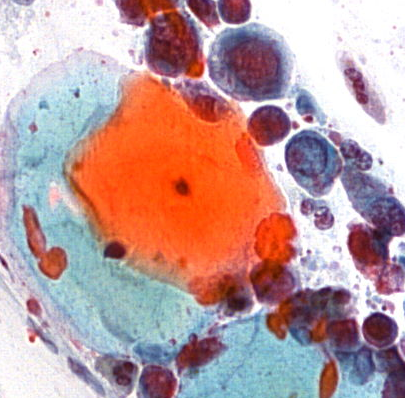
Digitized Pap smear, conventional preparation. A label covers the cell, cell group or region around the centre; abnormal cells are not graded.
Classified as epithelial cell abnormality.